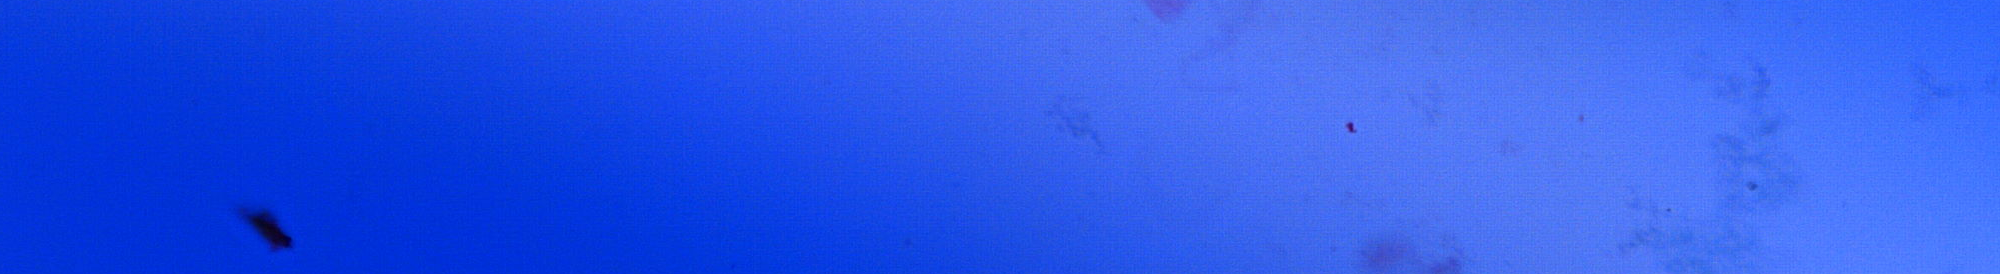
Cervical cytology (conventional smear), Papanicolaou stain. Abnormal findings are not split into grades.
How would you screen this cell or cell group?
Seen here: not suitable for evaluation.